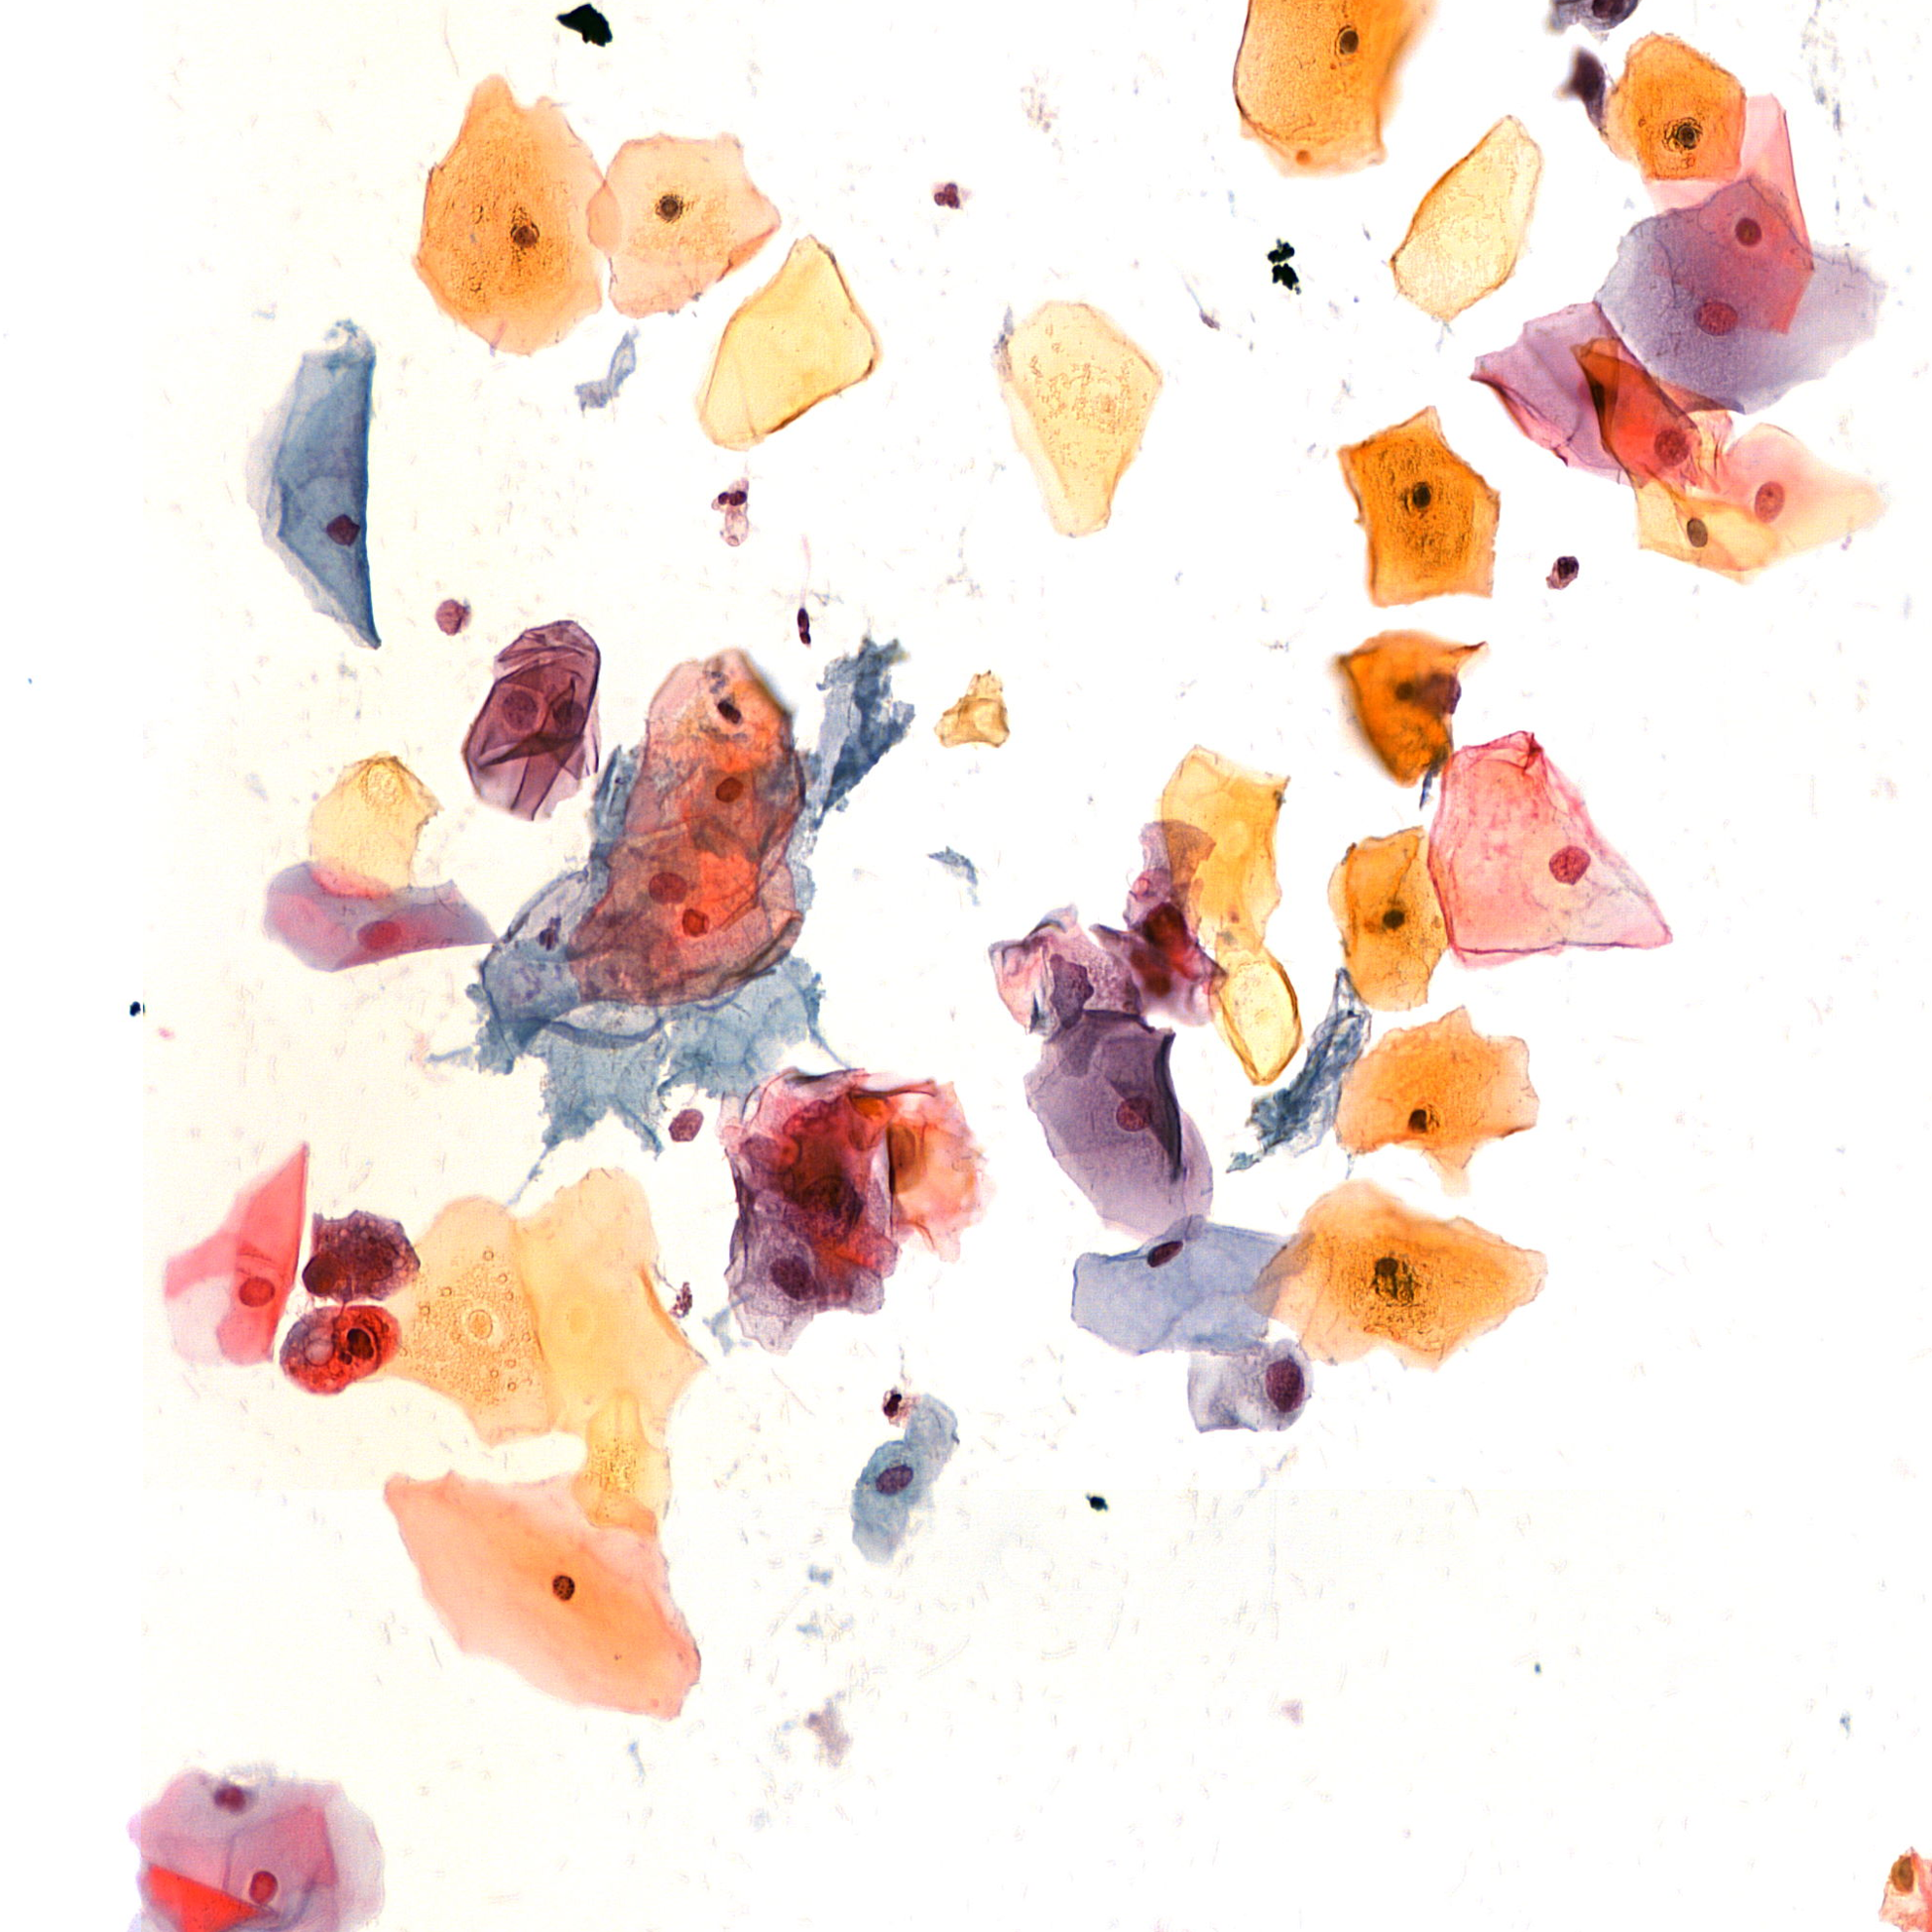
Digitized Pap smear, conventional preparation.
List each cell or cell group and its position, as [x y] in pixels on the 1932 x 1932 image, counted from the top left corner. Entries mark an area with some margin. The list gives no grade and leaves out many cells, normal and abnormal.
- [1725 291]: normal cells (NILM)
- [323 487]: normal cells (NILM)
- [534 716]: epithelial cell abnormality
- [371 915]: normal cells (NILM)
- [817 1202]: epithelial cell abnormality
- [260 1851]: normal cells (NILM)